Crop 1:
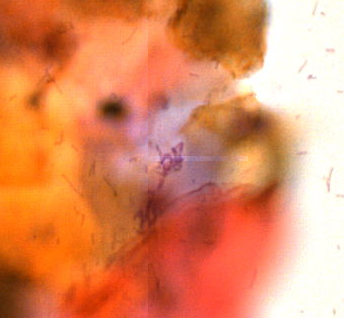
Cervical cytology (conventional smear), Papanicolaou stain.
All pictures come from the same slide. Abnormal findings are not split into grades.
Screening result: unsuitable for assessment
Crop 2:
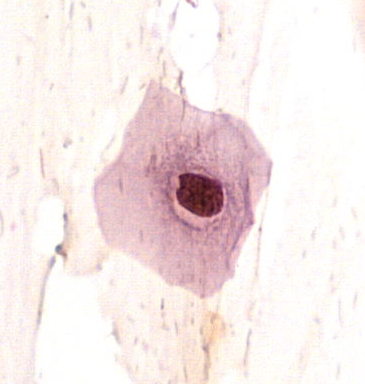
Screening result: abnormal cells (epithelial cell abnormality)
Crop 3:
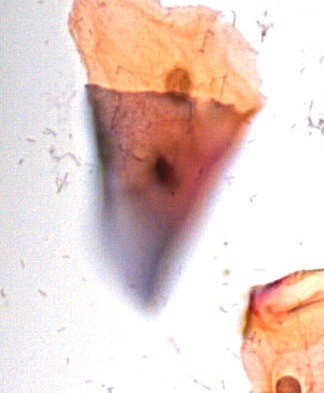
Screening result: normal cells (NILM)